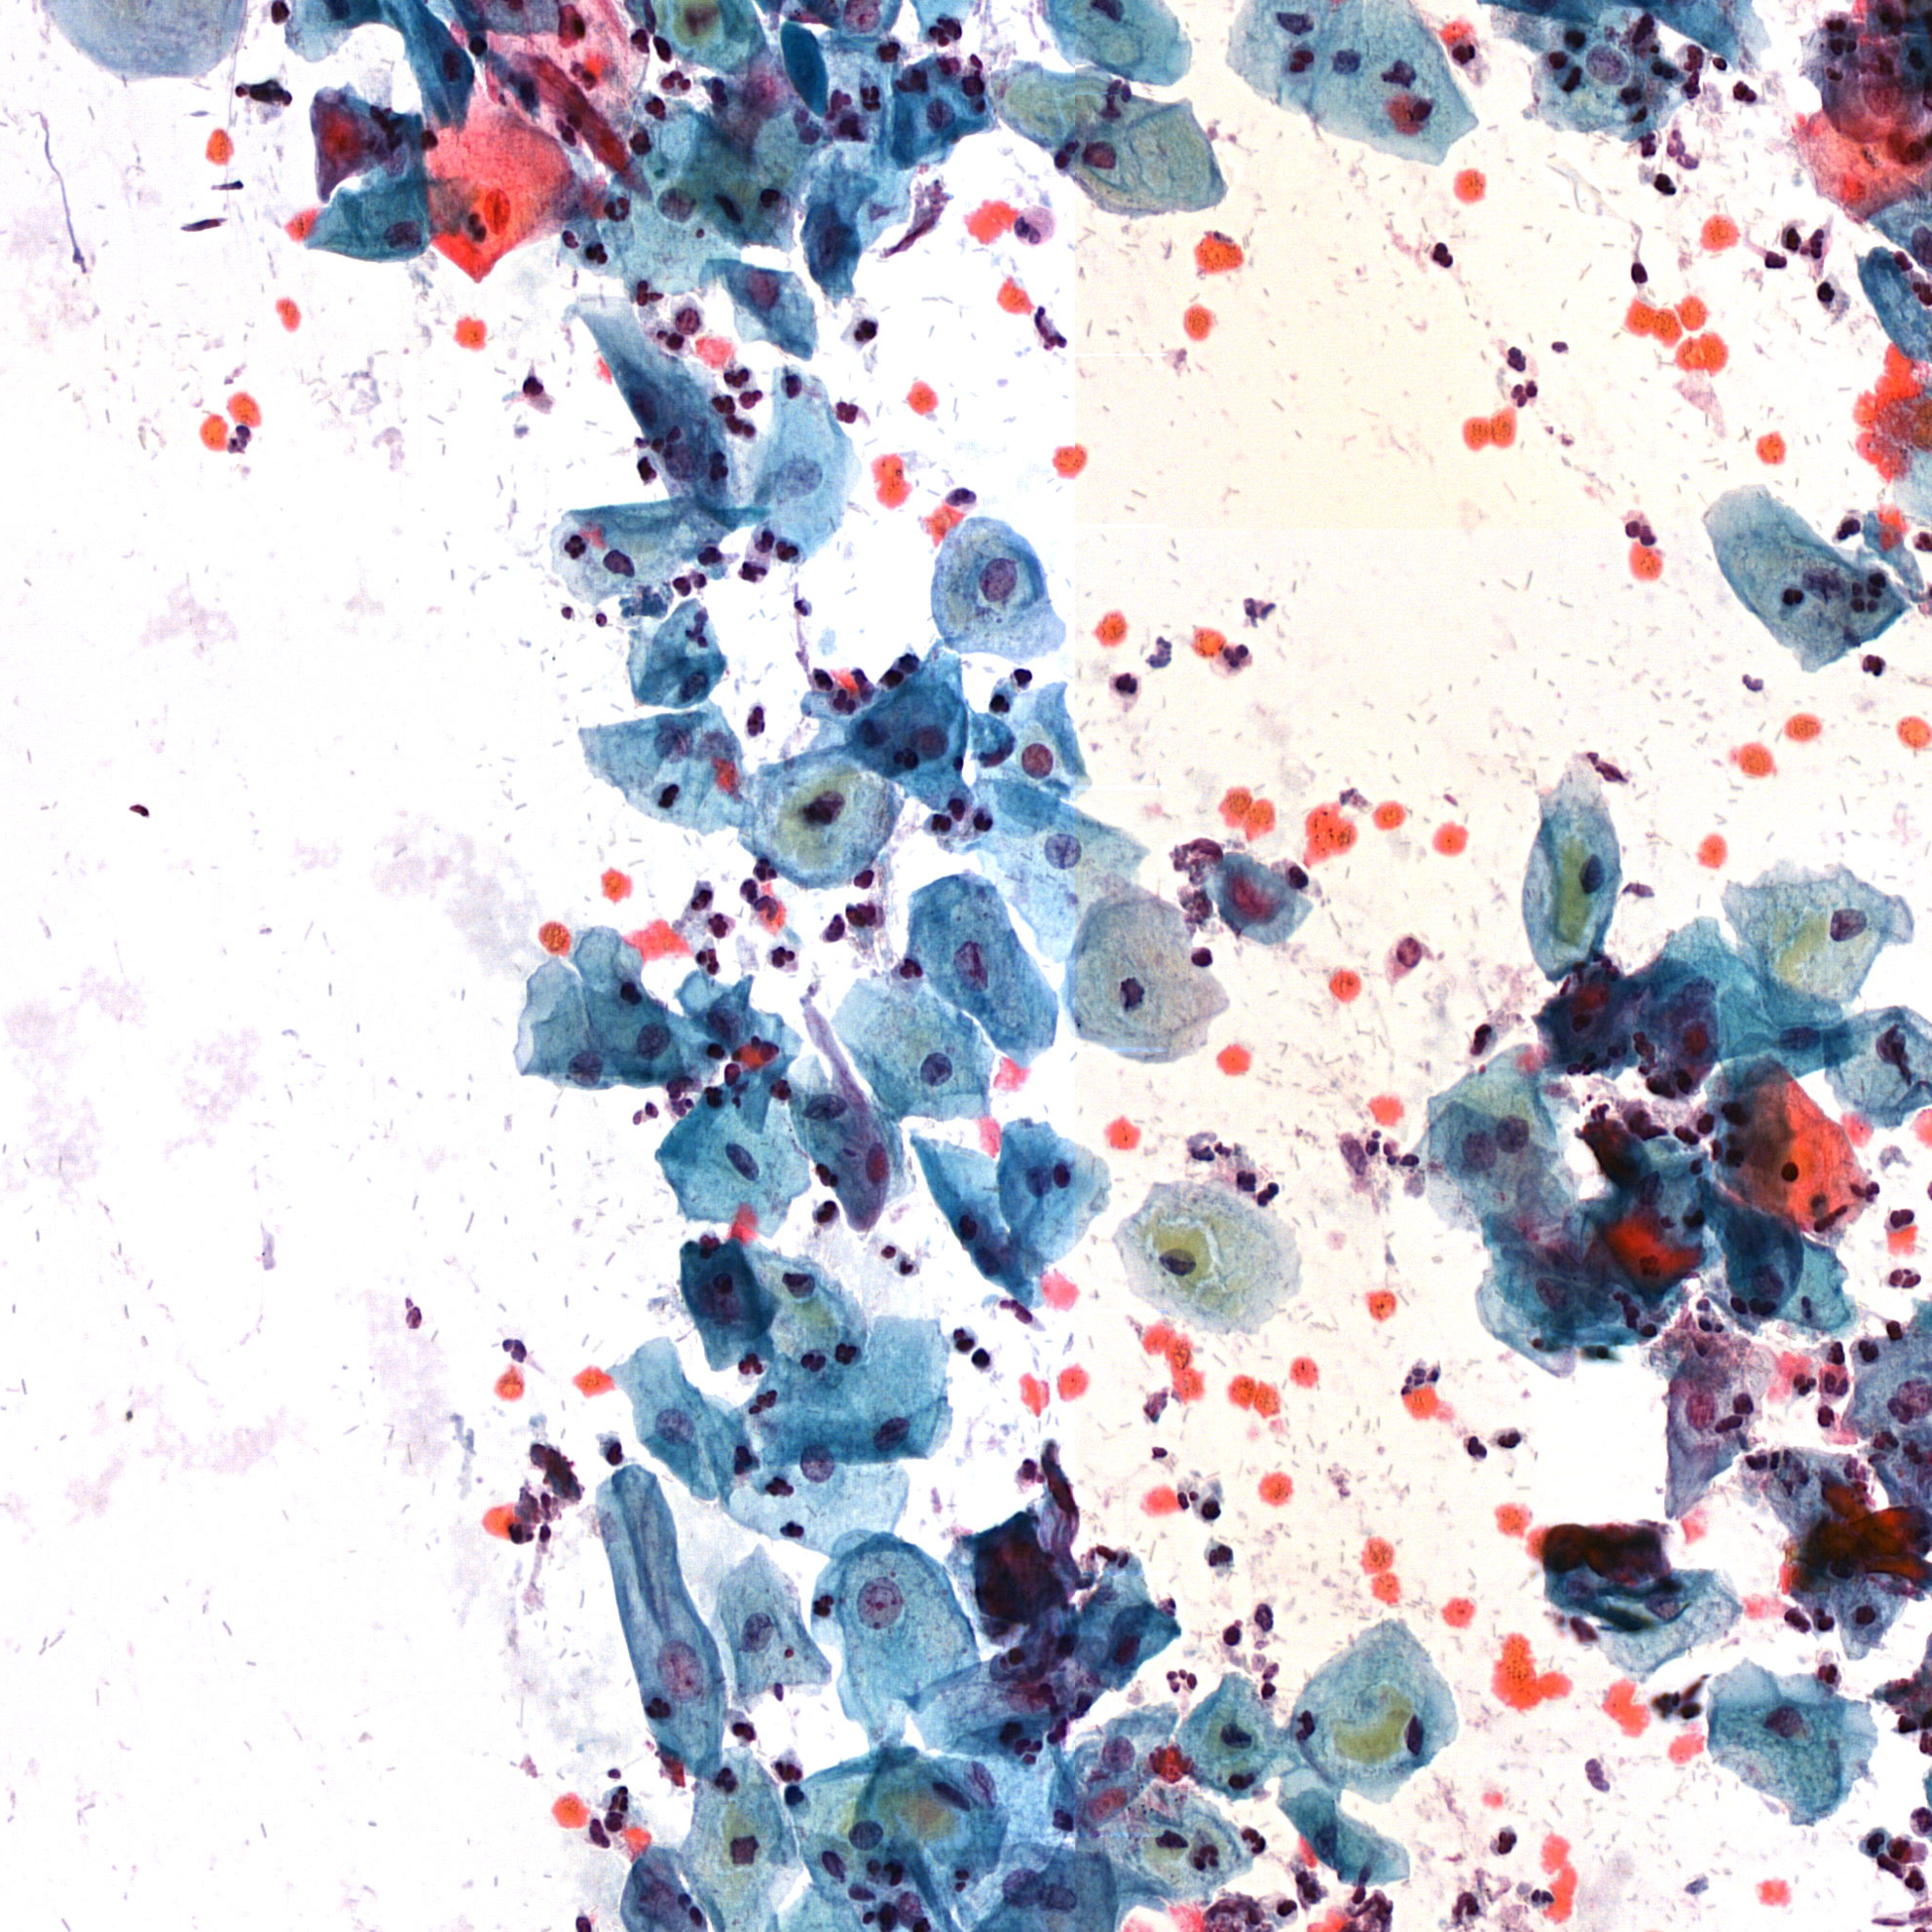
Papanicolaou-stained cervical smear.
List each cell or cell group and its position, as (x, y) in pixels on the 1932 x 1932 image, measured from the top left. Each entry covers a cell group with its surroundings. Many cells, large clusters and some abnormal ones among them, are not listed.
- (699, 28): normal cells (NILM)
- (1352, 87): normal cells (NILM)
- (1781, 578): normal cells (NILM)
- (998, 590): normal cells (NILM)
- (1573, 878): normal cells (NILM)
- (947, 997): normal cells (NILM)
- (1019, 1209): normal cells (NILM)
- (1212, 1251): normal cells (NILM)
- (1109, 1639): normal cells (NILM)
- (1773, 1744): normal cells (NILM)